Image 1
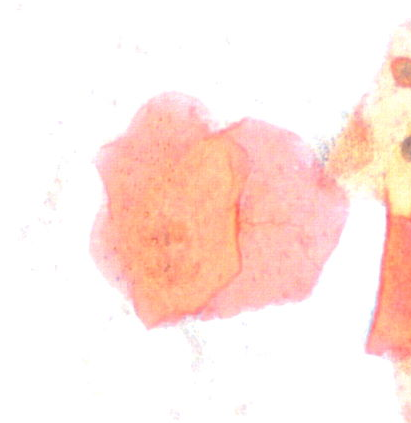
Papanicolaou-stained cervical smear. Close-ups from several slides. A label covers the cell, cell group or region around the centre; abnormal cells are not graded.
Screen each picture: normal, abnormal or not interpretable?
Read as unsuitable for assessment.
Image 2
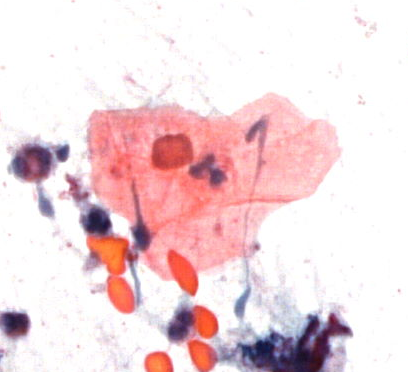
Abnormal cells (epithelial cell abnormality).
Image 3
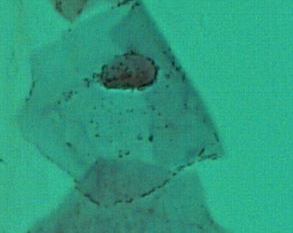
Interpretation: unsuitable for assessment.
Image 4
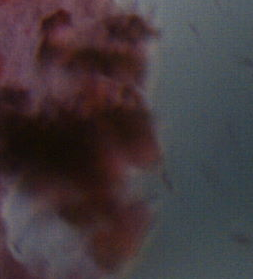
Seen here: unsuitable for assessment.
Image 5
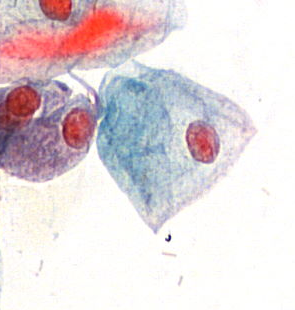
Seen here: abnormal cells (epithelial cell abnormality).
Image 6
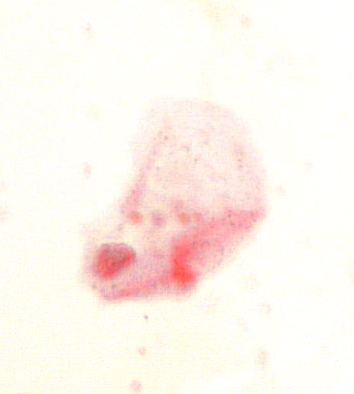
Read as unsuitable for assessment.
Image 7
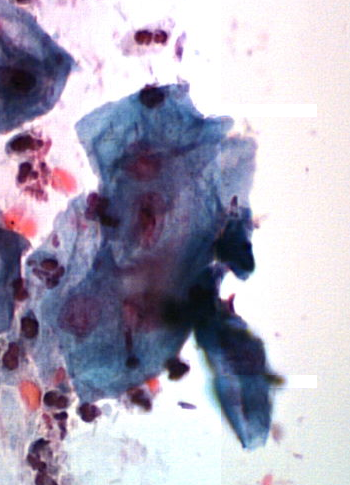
Abnormal cells (epithelial cell abnormality).
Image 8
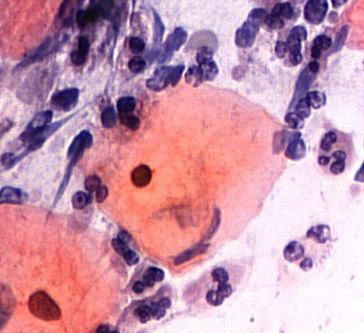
Interpretation: normal cells (NILM).